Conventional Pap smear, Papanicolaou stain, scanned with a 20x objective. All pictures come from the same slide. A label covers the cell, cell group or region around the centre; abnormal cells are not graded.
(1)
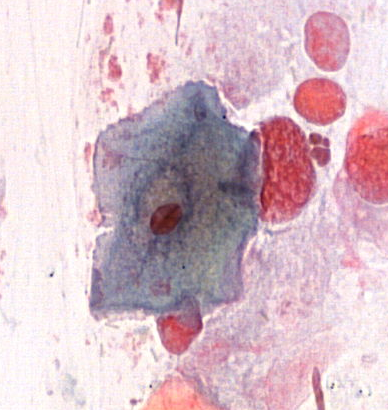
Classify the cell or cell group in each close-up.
Classified as normal cells (NILM).
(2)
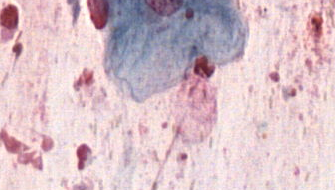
Seen here: not interpretable.
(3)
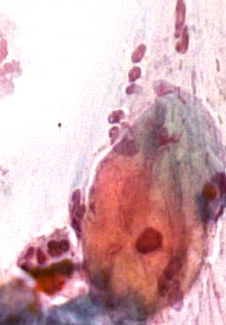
Classified as normal cells (NILM).
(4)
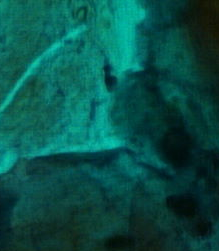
Not interpretable.
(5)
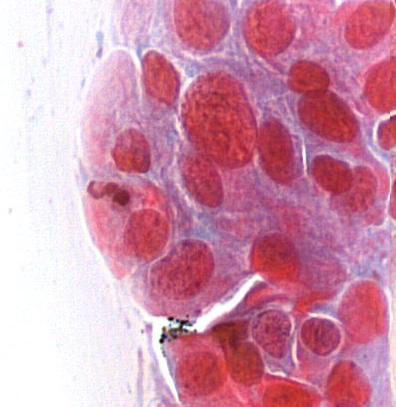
Read as abnormal epithelial cells.
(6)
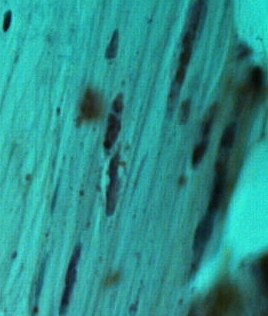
Seen here: not interpretable.
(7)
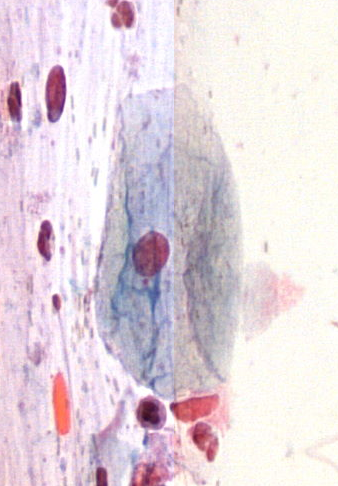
Interpretation: normal cells (NILM).
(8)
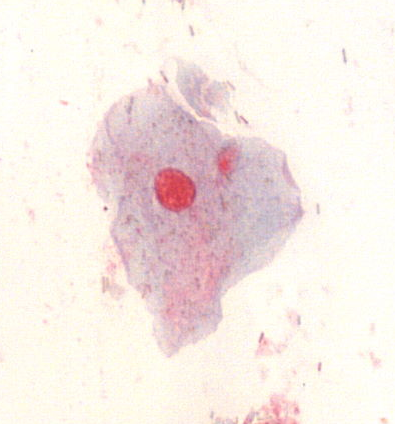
Normal cells (NILM).